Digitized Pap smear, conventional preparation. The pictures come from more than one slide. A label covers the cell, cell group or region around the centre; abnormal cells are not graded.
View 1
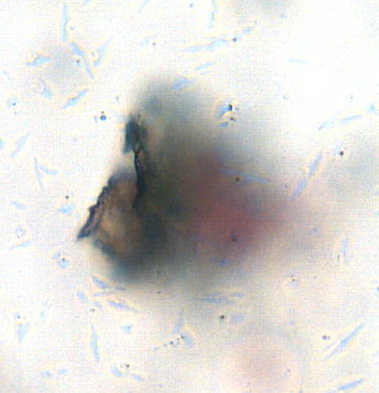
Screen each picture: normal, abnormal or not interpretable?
Read as unsuitable for assessment.
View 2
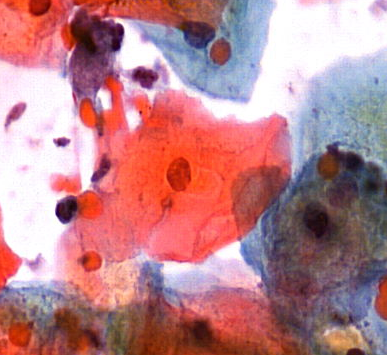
No epithelial abnormality (NILM).
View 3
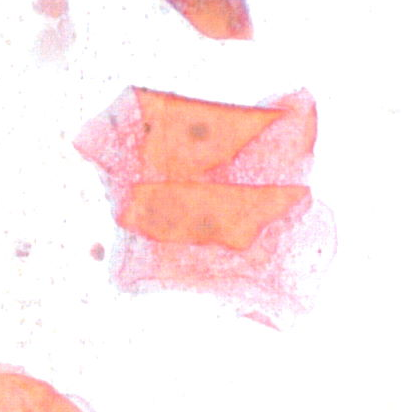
Read as no epithelial abnormality (NILM).
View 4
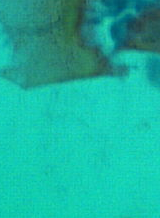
Unsuitable for assessment.